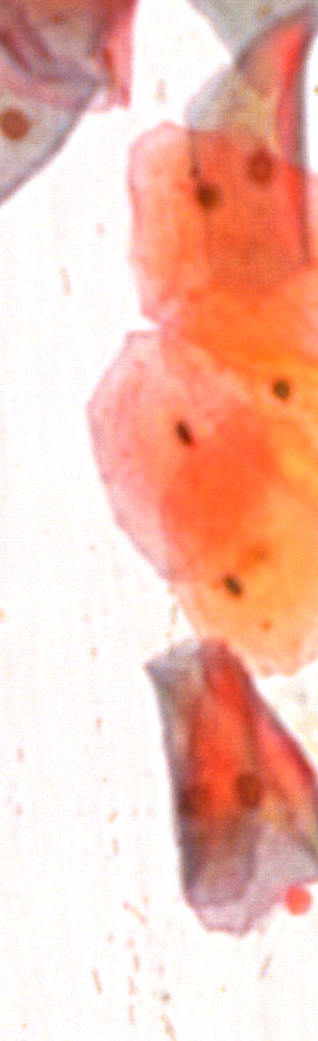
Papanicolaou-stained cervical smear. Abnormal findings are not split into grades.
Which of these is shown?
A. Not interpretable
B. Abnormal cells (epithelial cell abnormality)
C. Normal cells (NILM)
C. Normal cells (NILM)